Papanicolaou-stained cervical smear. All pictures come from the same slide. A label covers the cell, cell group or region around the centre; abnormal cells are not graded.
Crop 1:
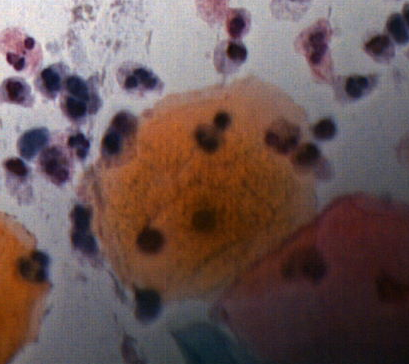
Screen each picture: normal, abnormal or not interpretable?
Classified as normal, NILM.
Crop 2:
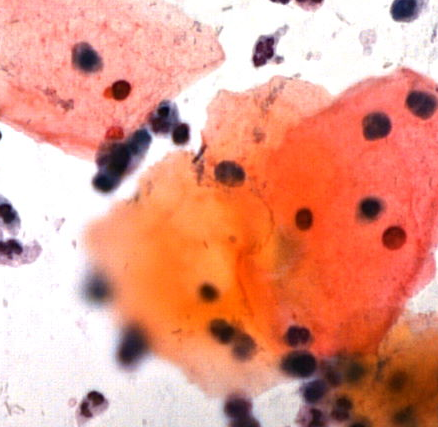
Seen here: normal, NILM.
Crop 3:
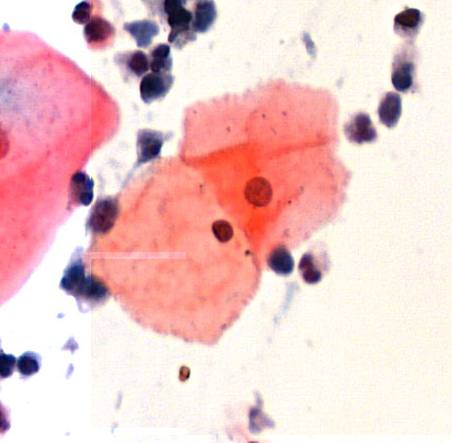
Classified as normal, NILM.
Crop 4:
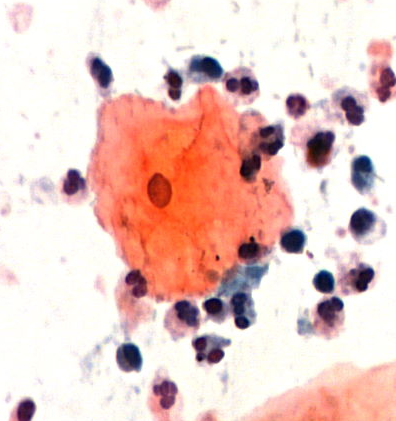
Normal, NILM.
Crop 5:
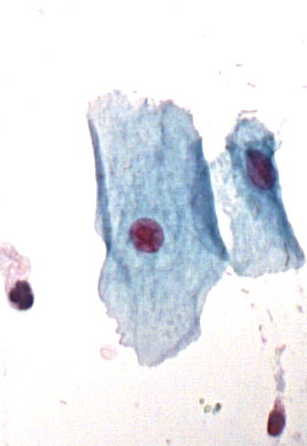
Seen here: normal, NILM.